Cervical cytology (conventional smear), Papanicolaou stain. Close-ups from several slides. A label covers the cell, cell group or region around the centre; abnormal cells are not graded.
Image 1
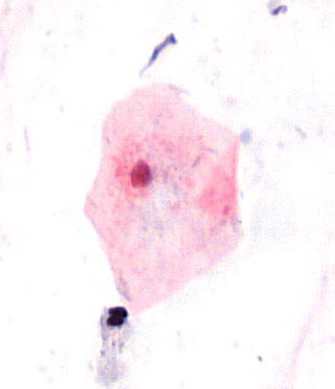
Read as no epithelial abnormality (NILM).
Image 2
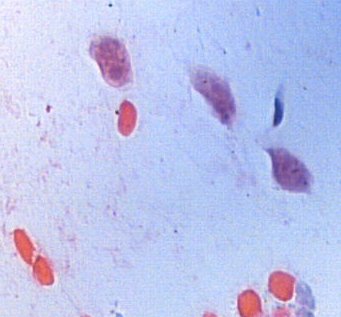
Classified as not suitable for evaluation.
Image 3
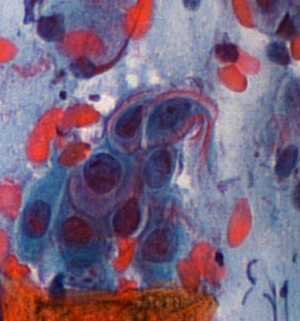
Classified as no epithelial abnormality (NILM).
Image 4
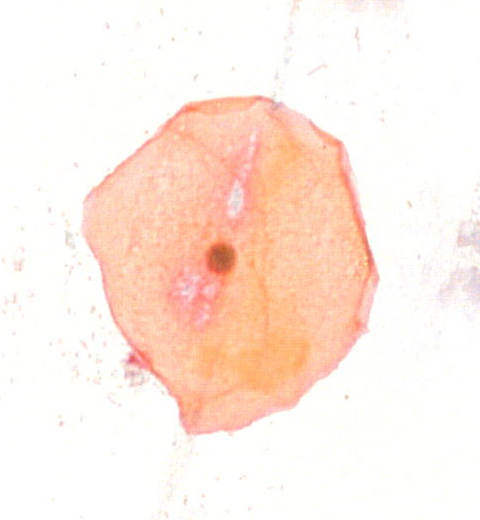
Classified as no epithelial abnormality (NILM).
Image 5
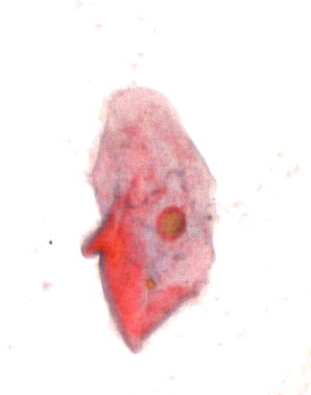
Seen here: no epithelial abnormality (NILM).
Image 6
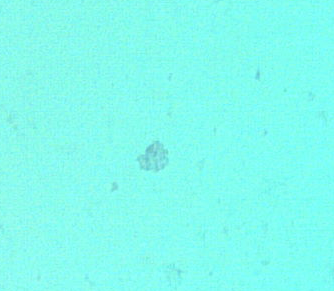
Interpretation: not suitable for evaluation.
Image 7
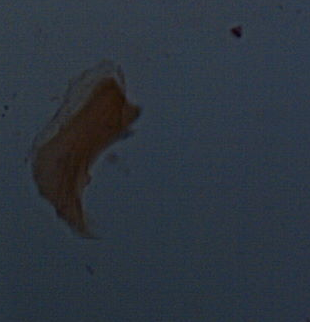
Seen here: not suitable for evaluation.
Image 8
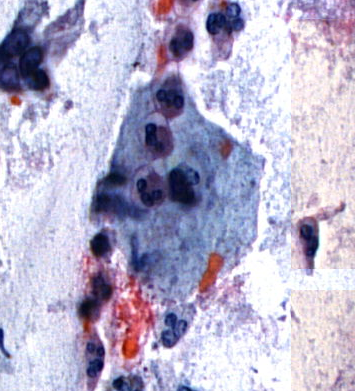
No epithelial abnormality (NILM).